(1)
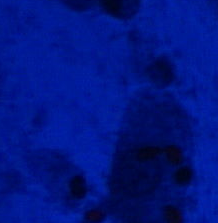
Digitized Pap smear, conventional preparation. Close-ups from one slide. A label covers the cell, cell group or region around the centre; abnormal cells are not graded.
Seen here: not interpretable.
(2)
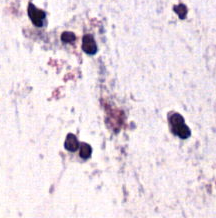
Not interpretable.
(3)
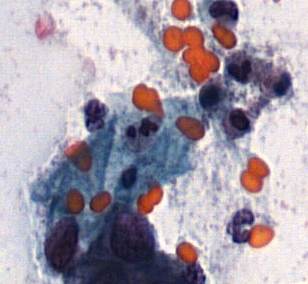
Classified as not interpretable.
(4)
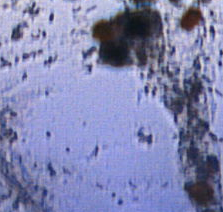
Not interpretable.
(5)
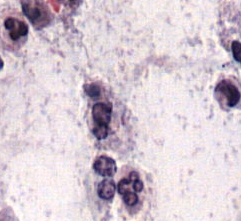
Seen here: not interpretable.
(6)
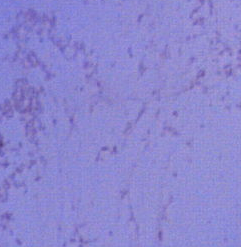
Read as not interpretable.
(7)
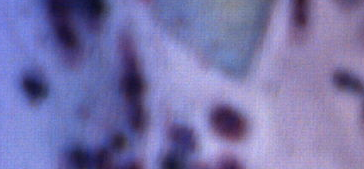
Read as not interpretable.
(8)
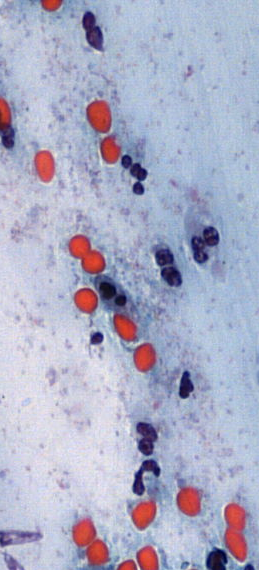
Seen here: not interpretable.